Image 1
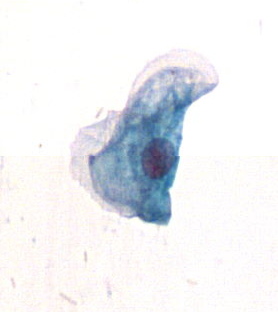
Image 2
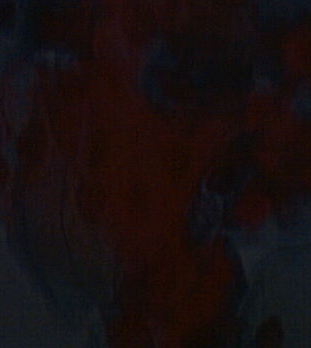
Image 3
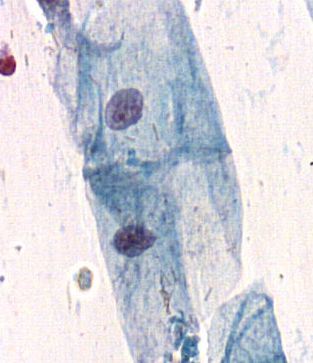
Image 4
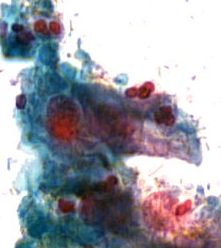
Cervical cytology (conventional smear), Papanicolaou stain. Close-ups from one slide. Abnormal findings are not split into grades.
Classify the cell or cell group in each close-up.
Image 1: normal, NILM
Image 2: not interpretable
Image 3: normal, NILM
Image 4: normal, NILM